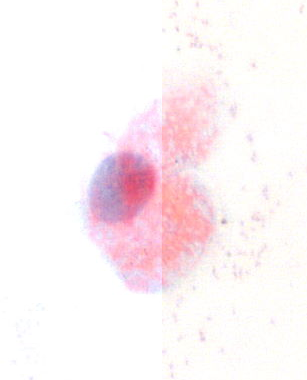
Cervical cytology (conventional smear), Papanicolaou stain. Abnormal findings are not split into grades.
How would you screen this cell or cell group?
Read as no epithelial abnormality (NILM).